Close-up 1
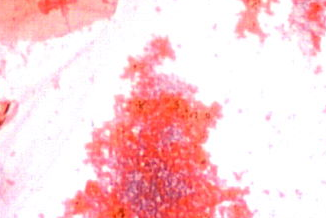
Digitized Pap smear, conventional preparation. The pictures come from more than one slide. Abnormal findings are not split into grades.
Classified as unsuitable for assessment.
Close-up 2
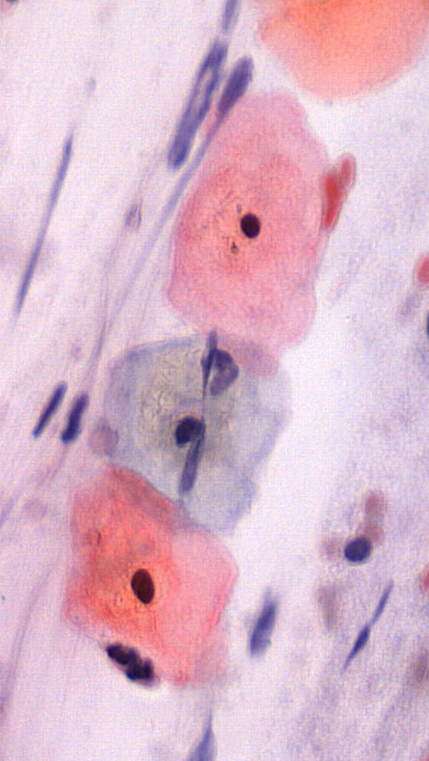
Classified as normal cells (NILM).
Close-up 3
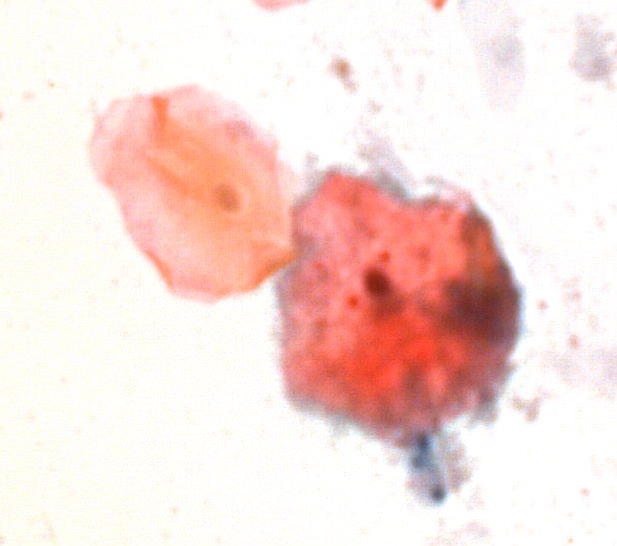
Interpretation: normal cells (NILM).
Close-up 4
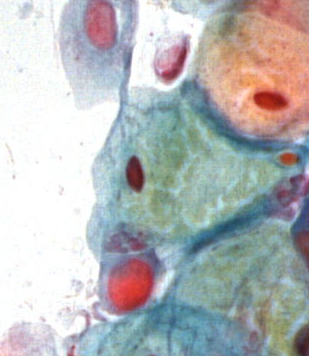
Classified as abnormal epithelial cells.
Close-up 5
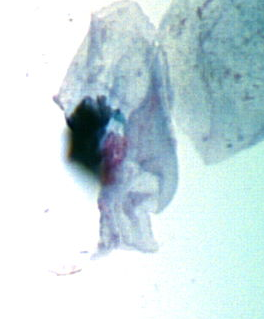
Interpretation: unsuitable for assessment.